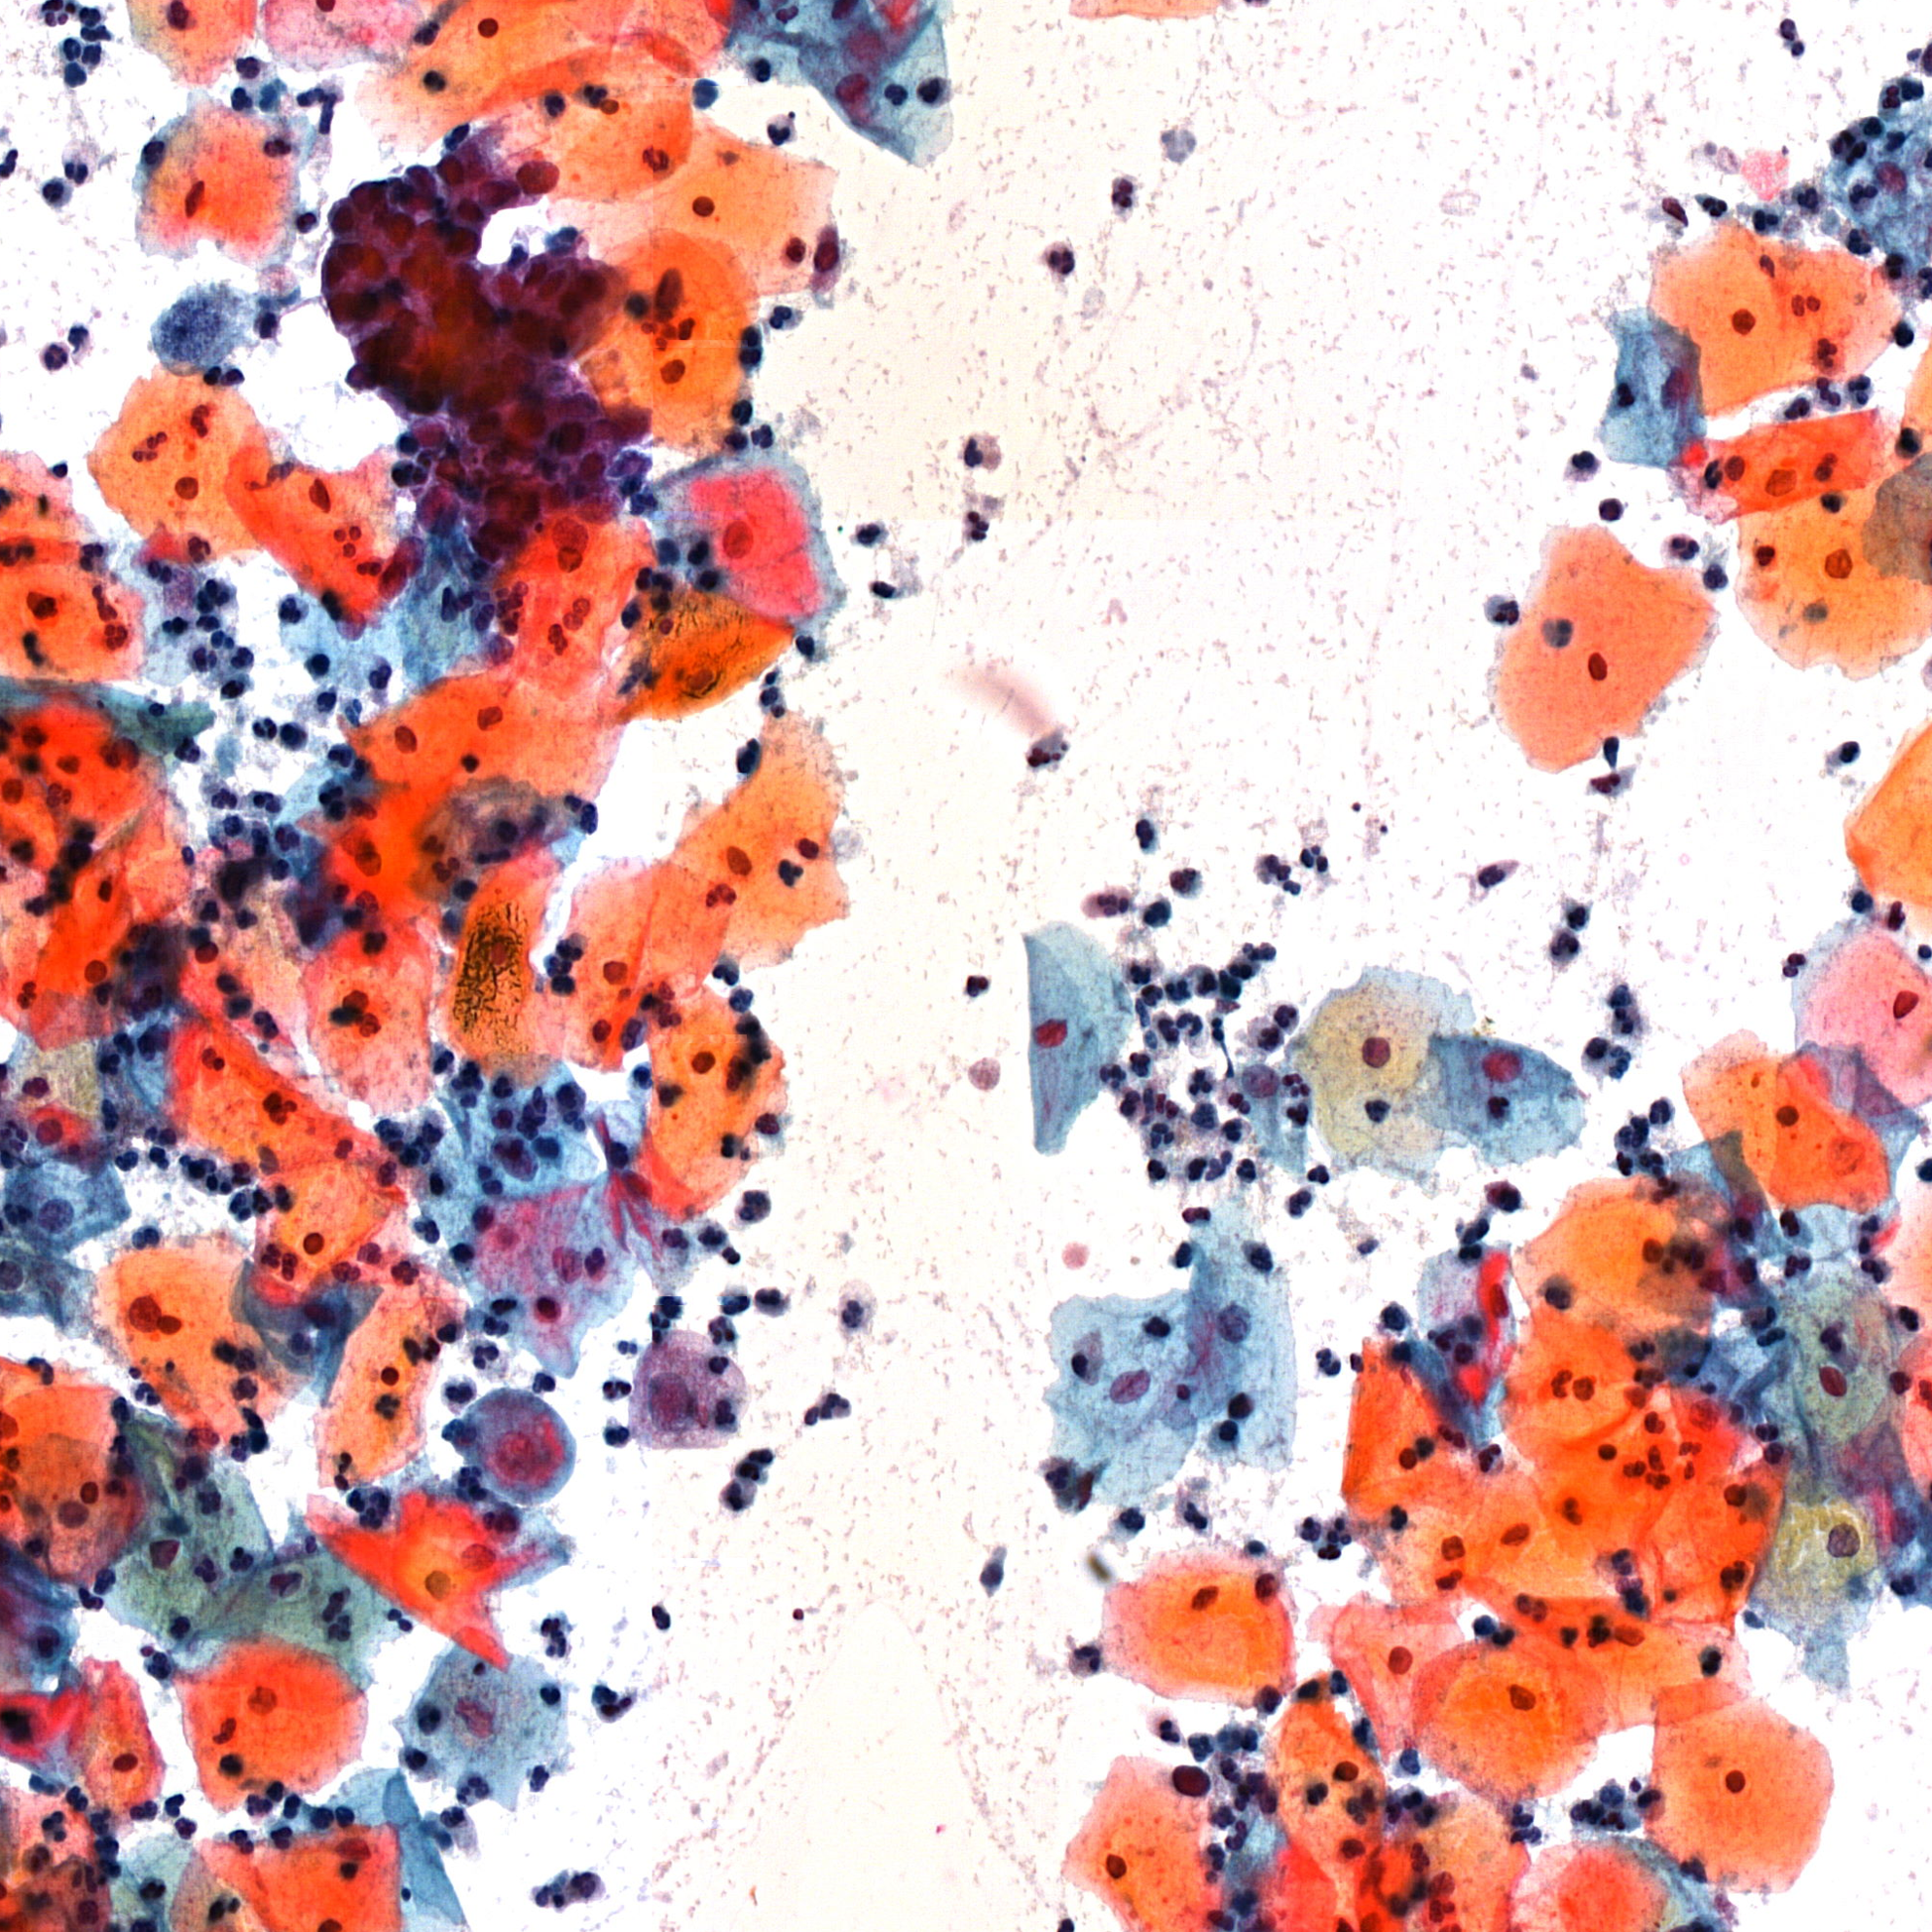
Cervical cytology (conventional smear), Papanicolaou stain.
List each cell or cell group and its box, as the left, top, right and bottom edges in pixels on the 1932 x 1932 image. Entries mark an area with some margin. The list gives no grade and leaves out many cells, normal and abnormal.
1. No epithelial abnormality (NILM): left=342, top=690, right=674, bottom=991
2. No epithelial abnormality (NILM): left=1710, top=836, right=1932, bottom=1233
3. No epithelial abnormality (NILM): left=959, top=1145, right=1391, bottom=1591
4. Abnormal cells (epithelial cell abnormality): left=543, top=1251, right=832, bottom=1535